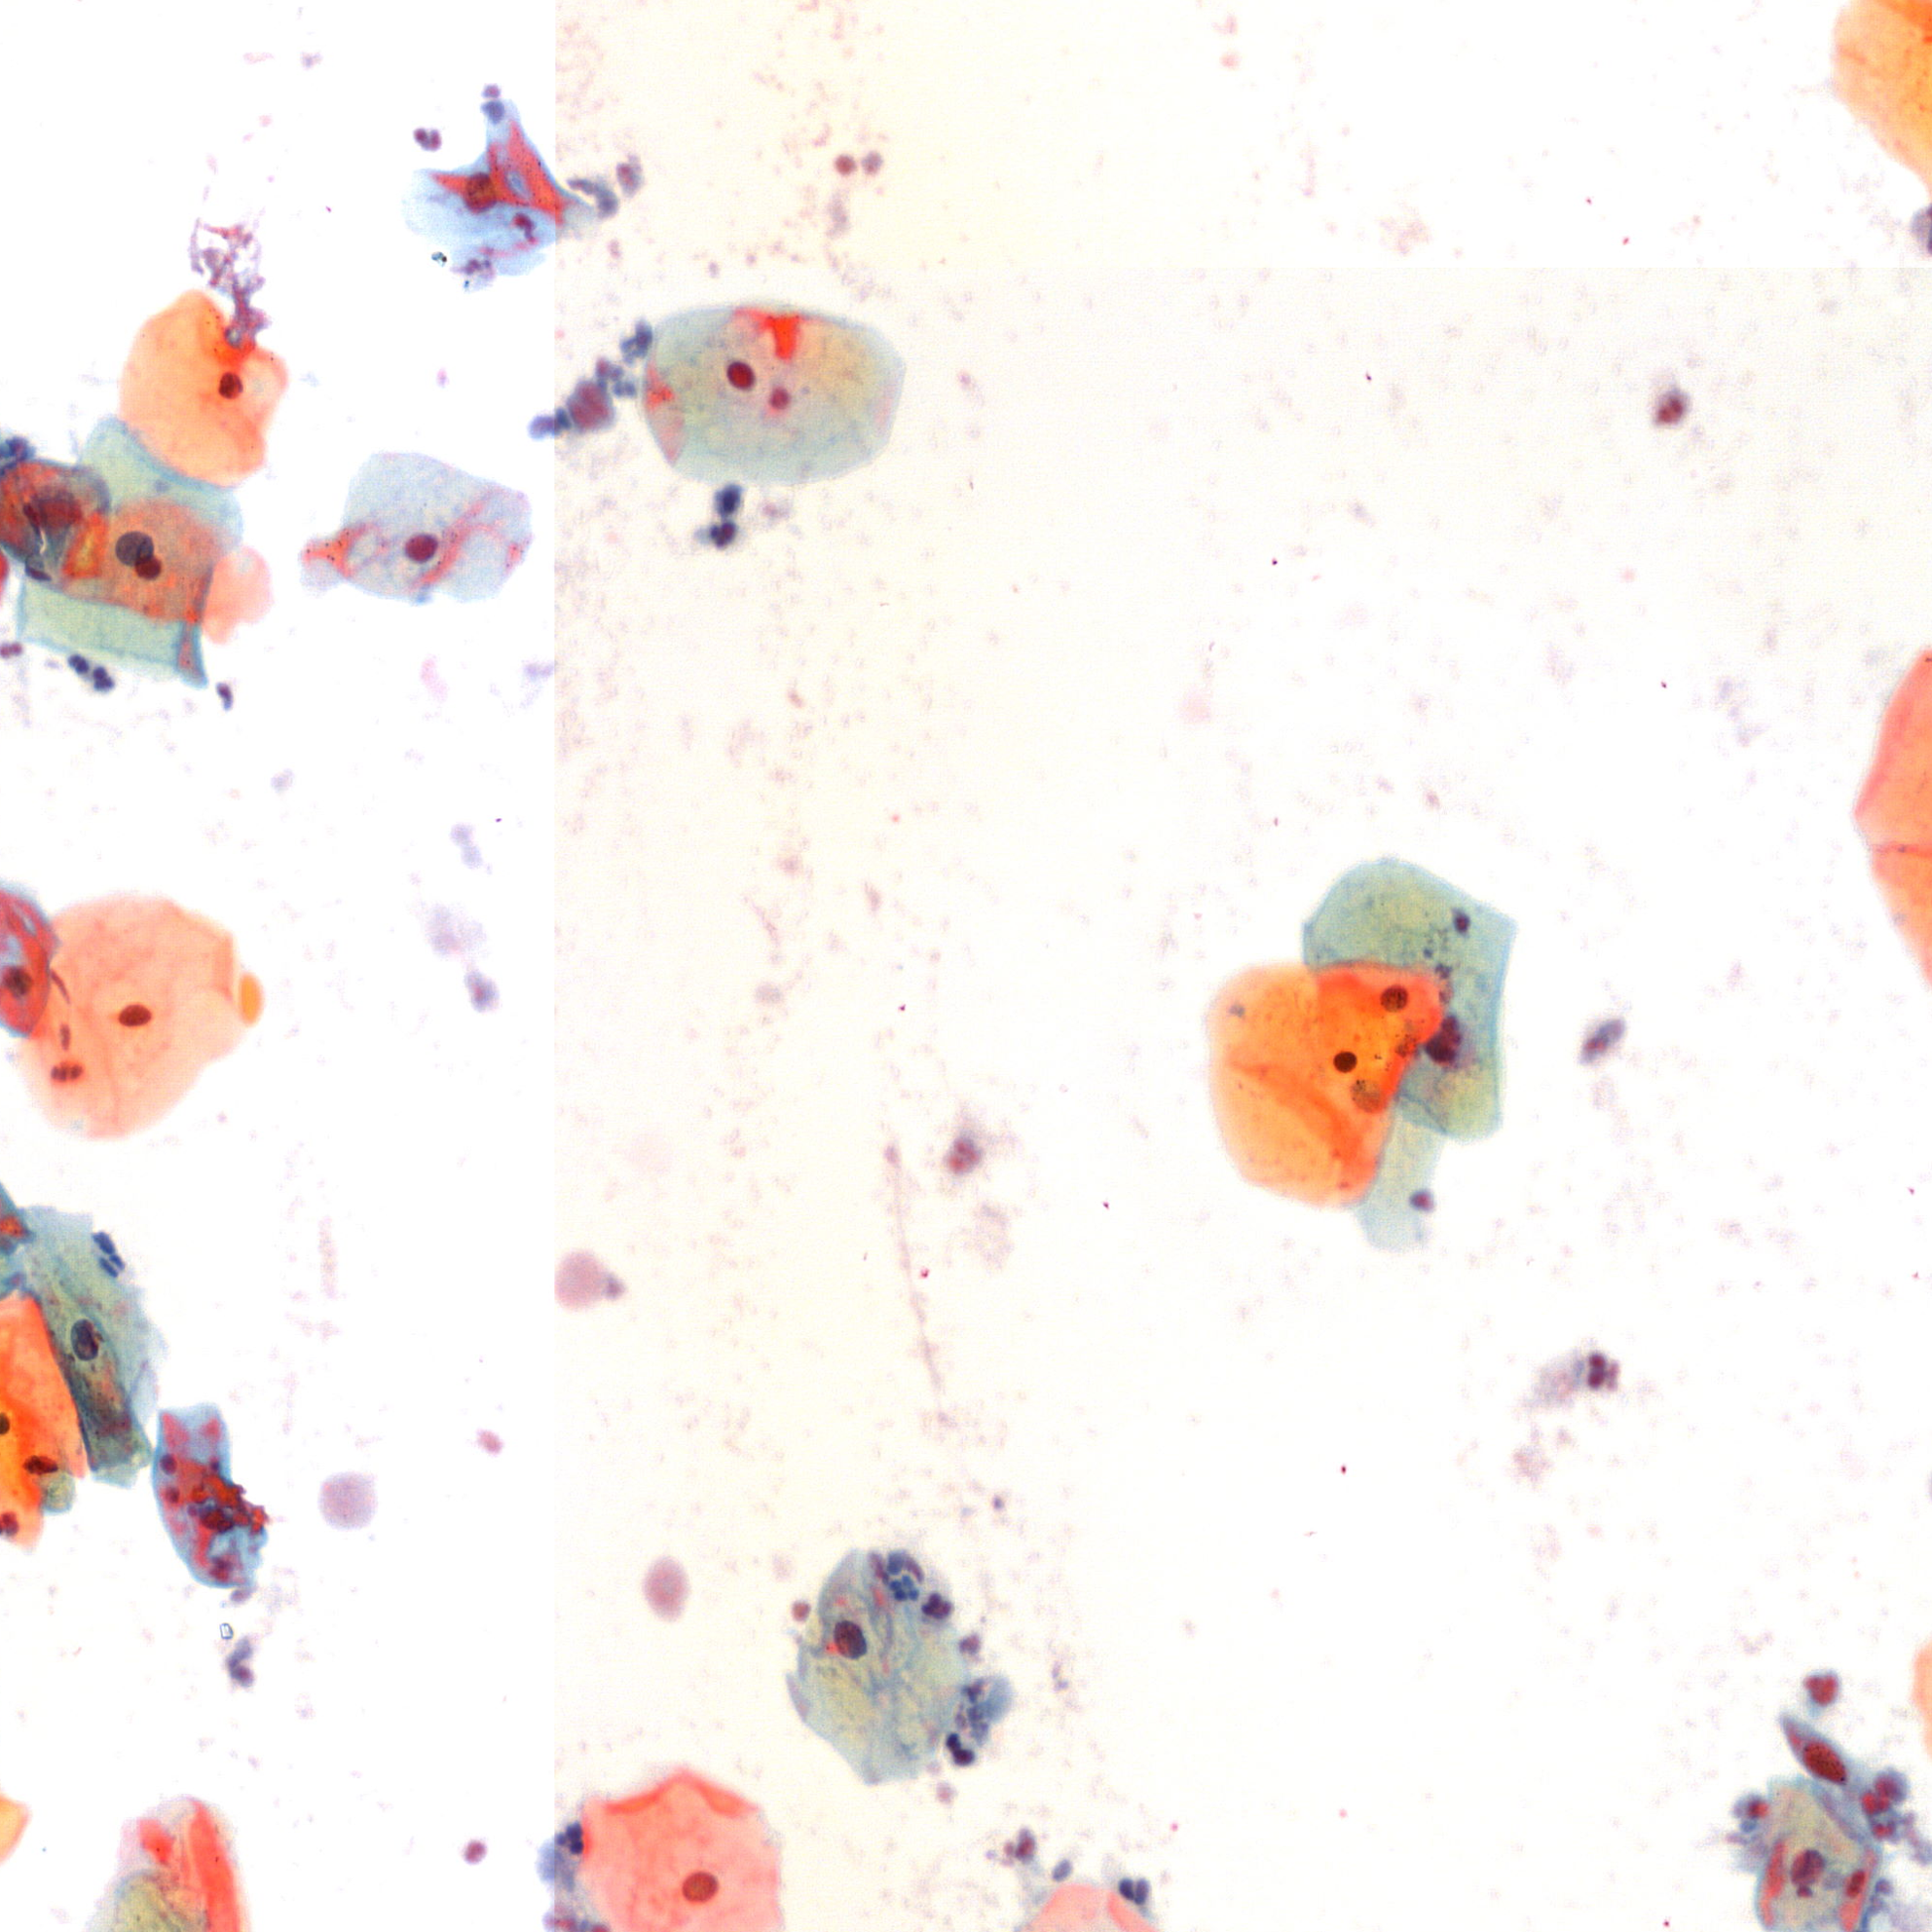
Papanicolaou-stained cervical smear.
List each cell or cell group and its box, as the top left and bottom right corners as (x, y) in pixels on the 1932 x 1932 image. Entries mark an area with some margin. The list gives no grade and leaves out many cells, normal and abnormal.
- (67, 1325), (353, 1676): not interpretable
- (706, 1462), (1094, 1867): no epithelial abnormality (NILM)